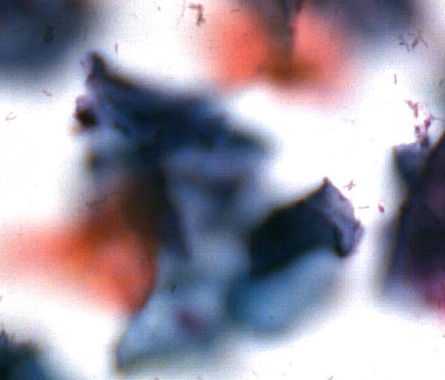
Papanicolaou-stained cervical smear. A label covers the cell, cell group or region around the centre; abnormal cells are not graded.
Screening result: not suitable for evaluation